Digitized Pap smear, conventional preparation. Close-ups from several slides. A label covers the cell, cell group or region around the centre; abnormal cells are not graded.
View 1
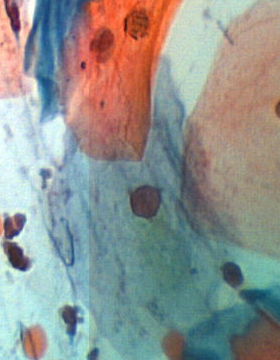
Seen here: normal cells (NILM).
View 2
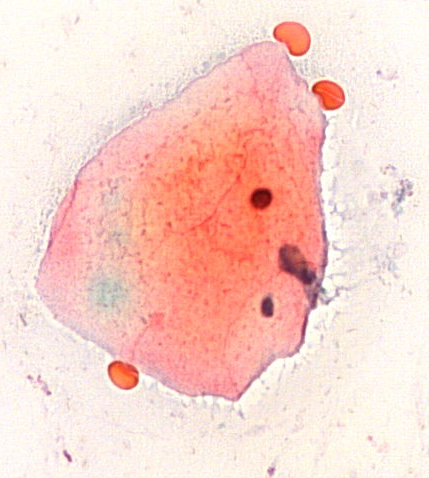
Read as normal cells (NILM).
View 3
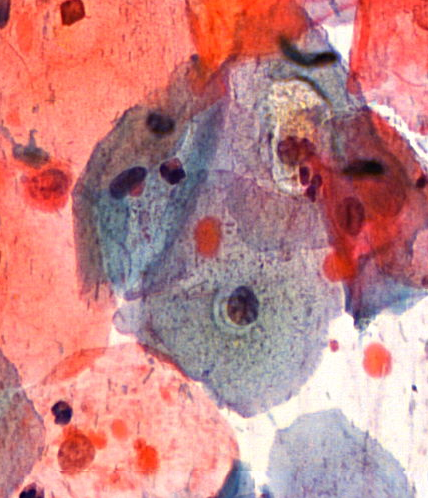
Read as normal cells (NILM).
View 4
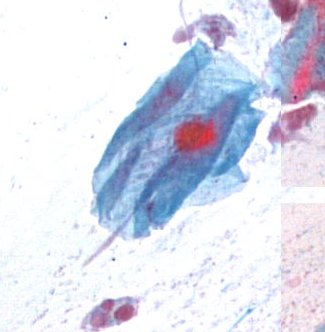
Classified as normal cells (NILM).